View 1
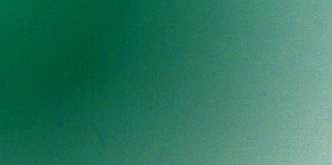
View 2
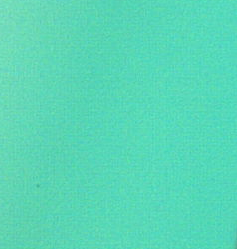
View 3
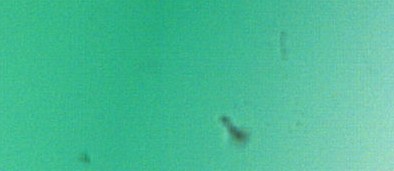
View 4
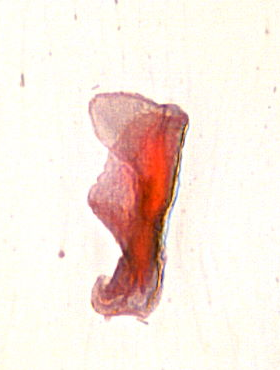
Cervical cytology (conventional smear), Papanicolaou stain.
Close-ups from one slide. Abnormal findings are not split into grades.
View 1: not interpretable
View 2: not interpretable
View 3: not interpretable
View 4: not interpretable